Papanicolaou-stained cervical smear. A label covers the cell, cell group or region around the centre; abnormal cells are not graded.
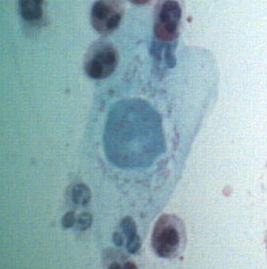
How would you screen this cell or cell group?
Seen here: epithelial cell abnormality.